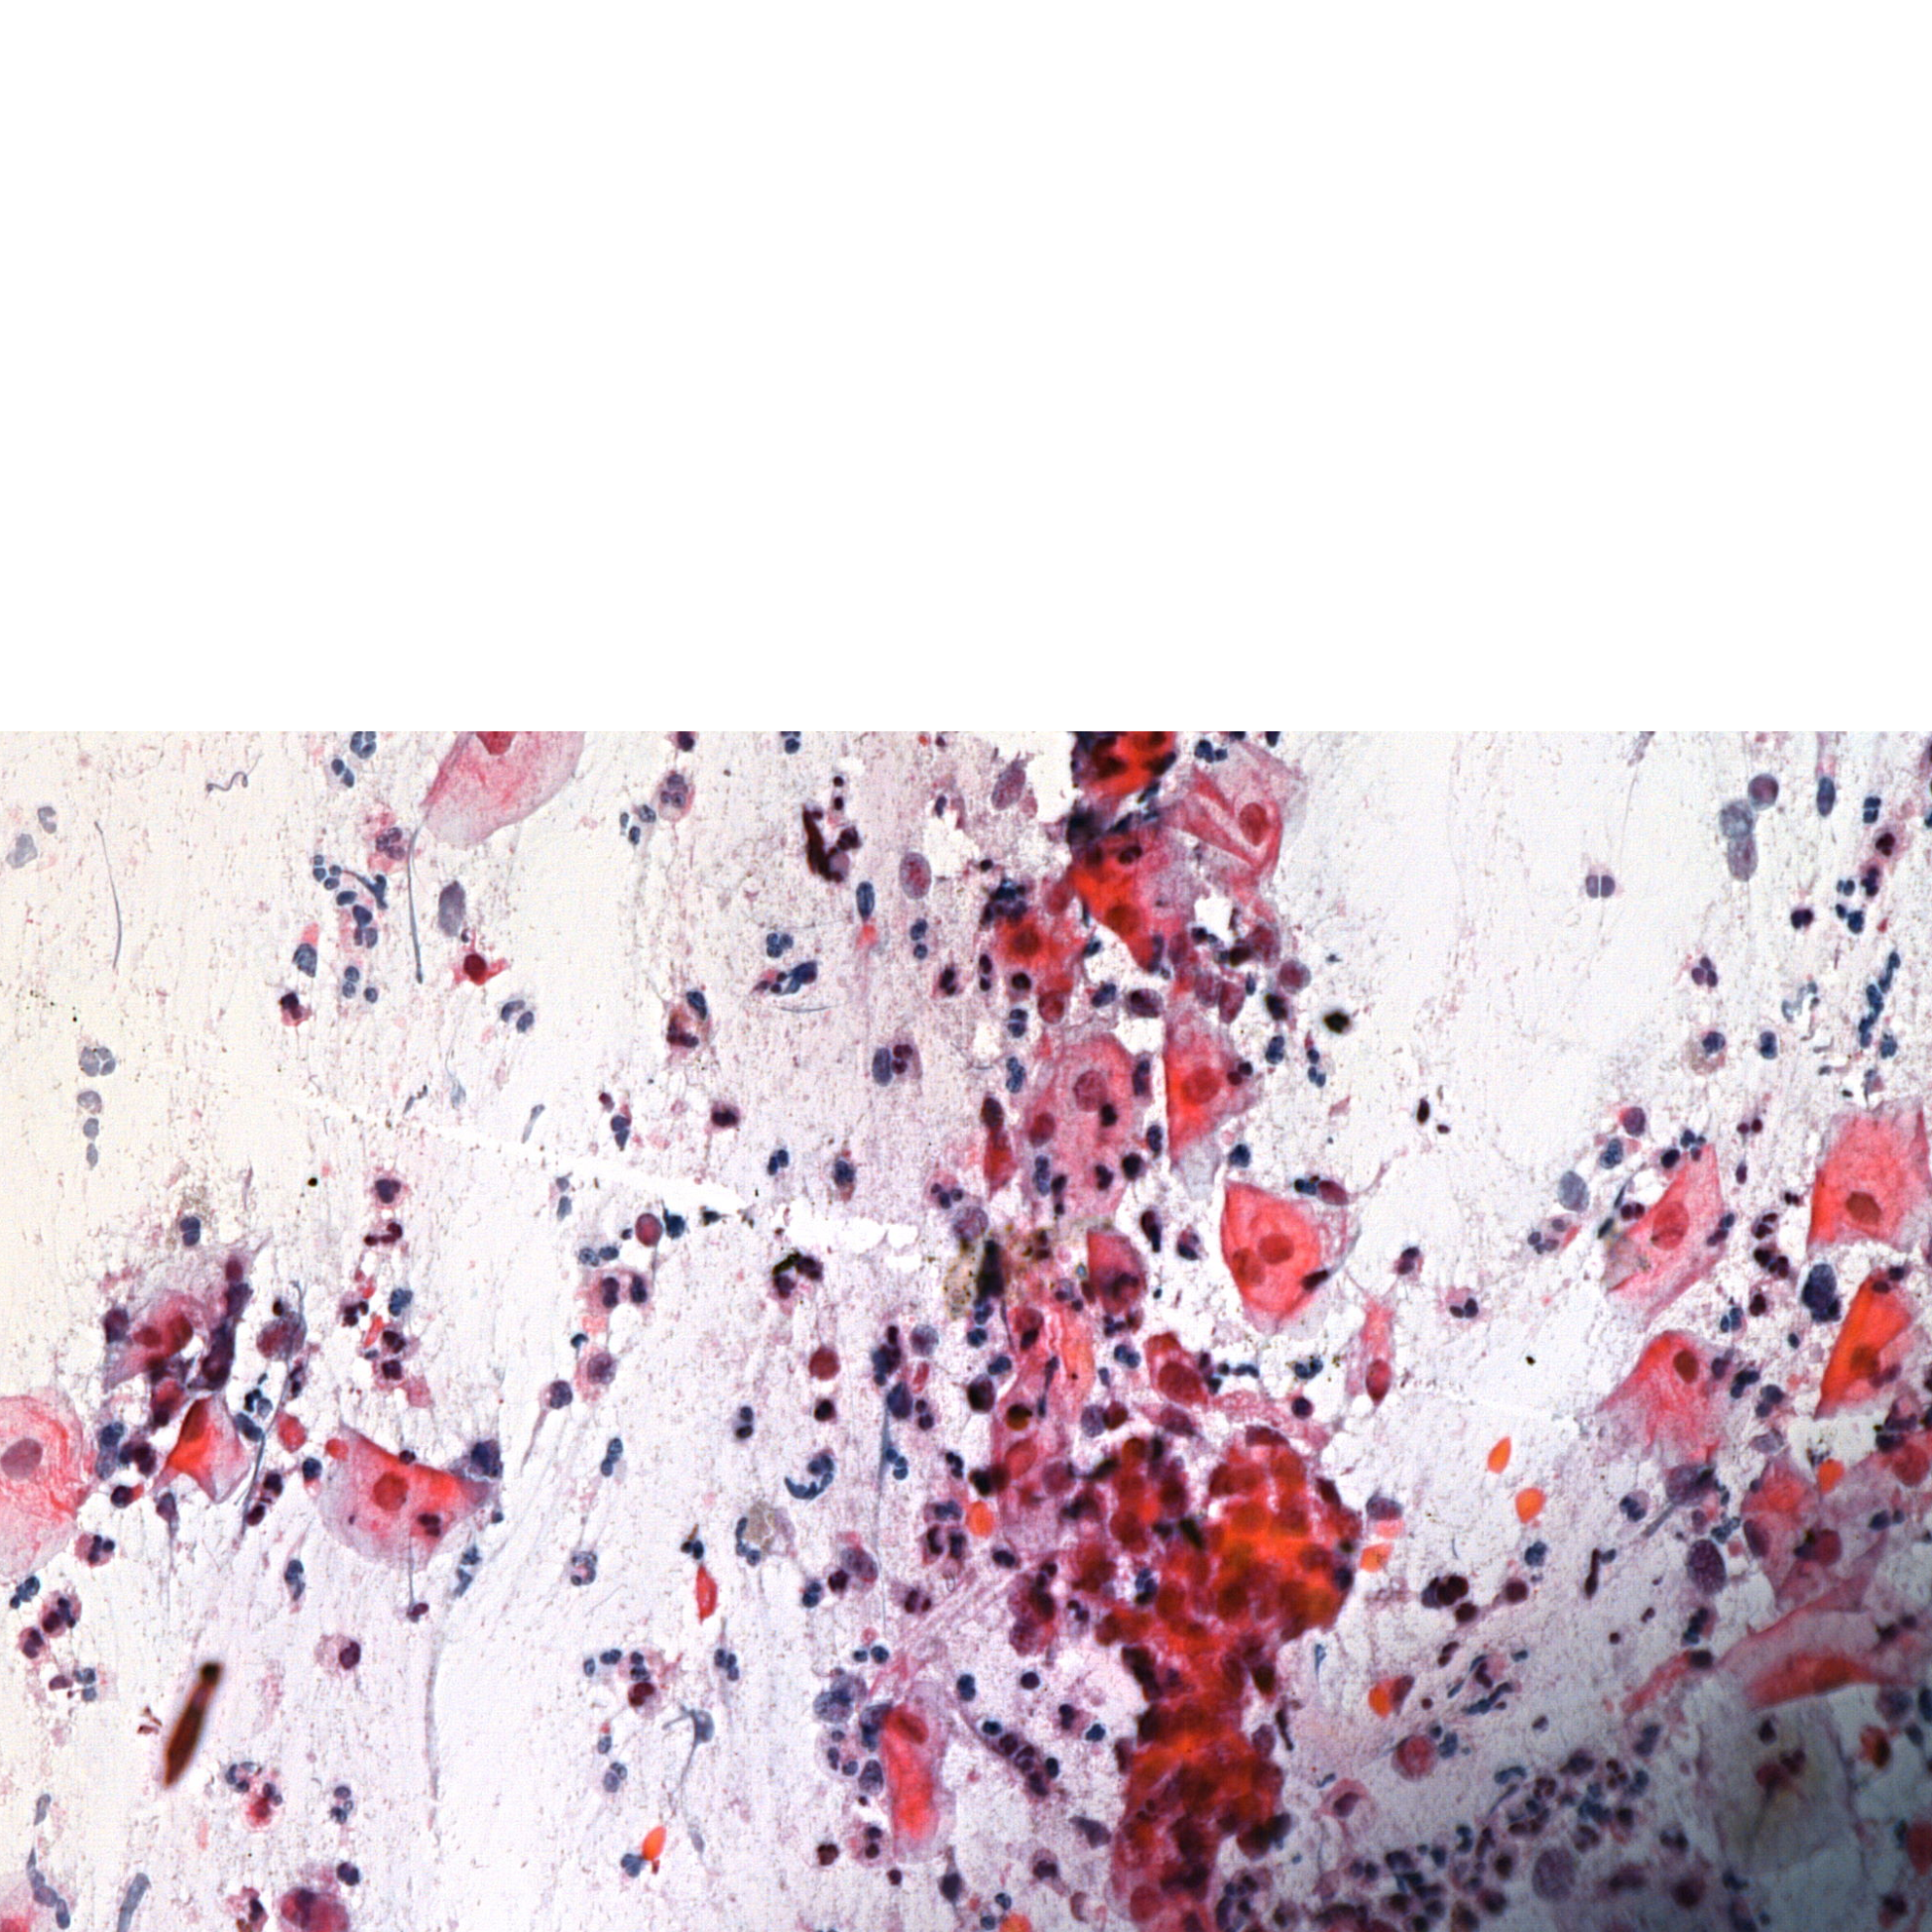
Digitized Pap smear, conventional preparation.
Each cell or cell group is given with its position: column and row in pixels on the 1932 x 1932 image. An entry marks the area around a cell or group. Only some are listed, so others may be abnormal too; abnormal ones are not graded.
1. Not interpretable: column 943, row 800
2. Normal cells (NILM): column 1872, row 1175
3. Epithelial cell abnormality: column 1669, row 1229
4. Epithelial cell abnormality: column 1277, row 1251
5. Not interpretable: column 218, row 1461